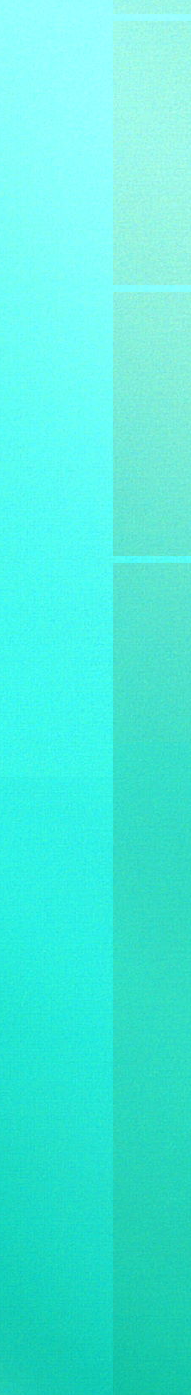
Digitized Pap smear, conventional preparation.
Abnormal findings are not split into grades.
Screening result: not suitable for evaluation